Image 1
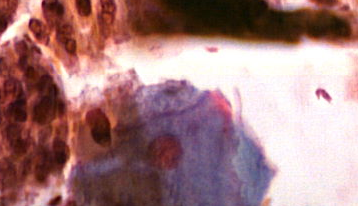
Cervical cytology (conventional smear), Papanicolaou stain.
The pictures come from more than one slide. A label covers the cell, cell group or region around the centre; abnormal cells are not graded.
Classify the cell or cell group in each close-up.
Seen here: no epithelial abnormality (NILM).
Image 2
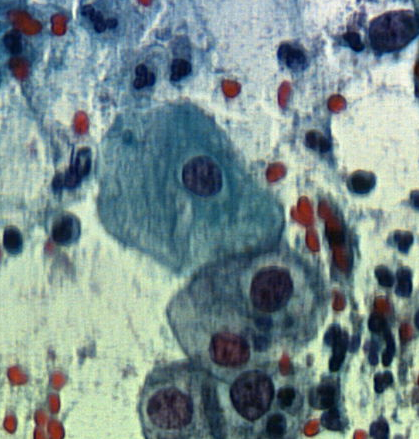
Interpretation: abnormal cells (epithelial cell abnormality).
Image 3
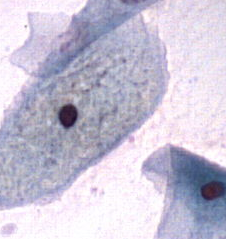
Interpretation: no epithelial abnormality (NILM).
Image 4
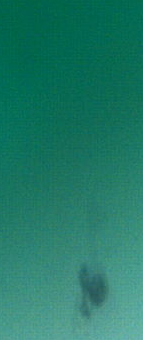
Seen here: not suitable for evaluation.